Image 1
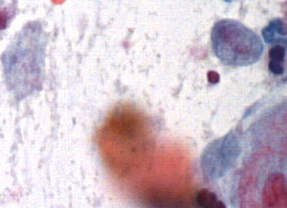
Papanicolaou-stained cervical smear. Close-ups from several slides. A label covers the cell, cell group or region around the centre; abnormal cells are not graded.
{"screening_result": "not interpretable"}
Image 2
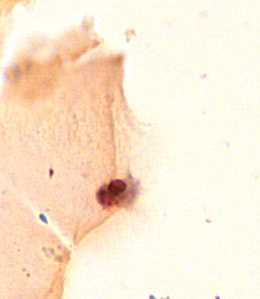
{"screening_result": "not interpretable"}
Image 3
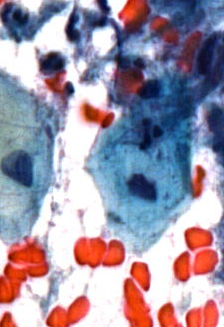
{"screening_result": "abnormal cells (epithelial cell abnormality)"}
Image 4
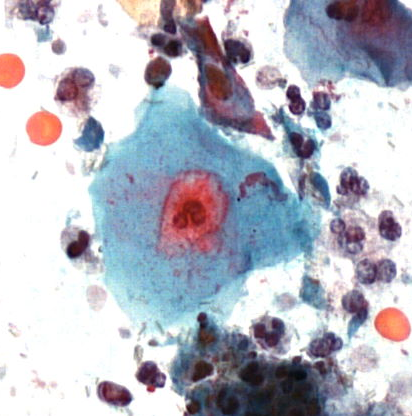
{"screening_result": "normal cells (NILM)"}
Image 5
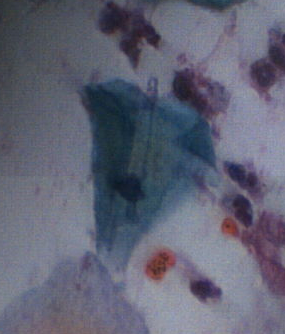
{"screening_result": "normal cells (NILM)"}